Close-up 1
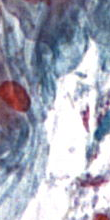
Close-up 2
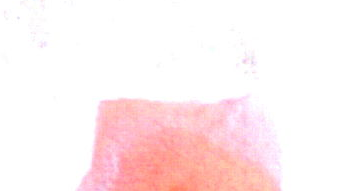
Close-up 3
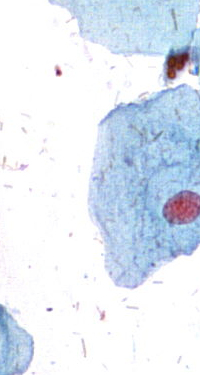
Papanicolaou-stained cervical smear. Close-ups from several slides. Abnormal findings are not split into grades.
{"close-up_1": "not interpretable", "close-up_2": "not interpretable", "close-up_3": "normal cells (NILM)"}